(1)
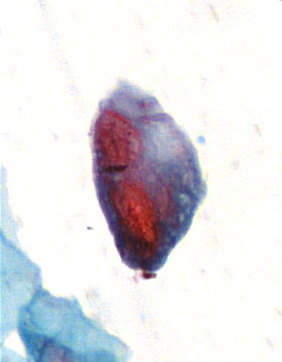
Digitized Pap smear, conventional preparation.
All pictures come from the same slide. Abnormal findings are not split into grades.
Screening result: abnormal epithelial cells
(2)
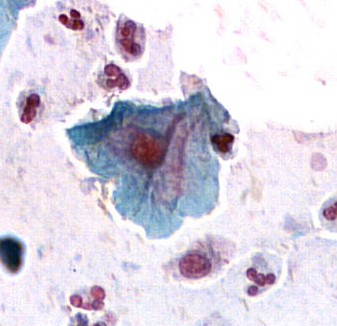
Screening result: negative for intraepithelial lesion or malignancy (NILM)
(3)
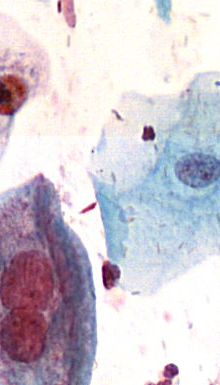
Screening result: abnormal epithelial cells
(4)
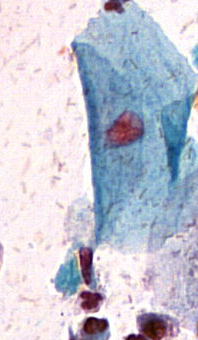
Screening result: negative for intraepithelial lesion or malignancy (NILM)
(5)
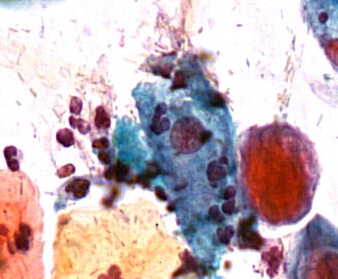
Screening result: negative for intraepithelial lesion or malignancy (NILM)
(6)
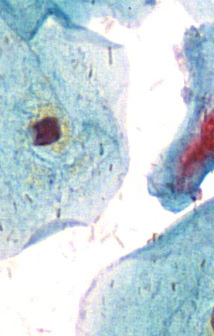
Screening result: negative for intraepithelial lesion or malignancy (NILM)